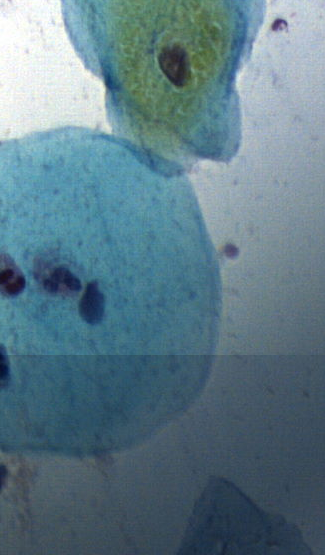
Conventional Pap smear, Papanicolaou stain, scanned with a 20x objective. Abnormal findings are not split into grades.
Screening result: not suitable for evaluation